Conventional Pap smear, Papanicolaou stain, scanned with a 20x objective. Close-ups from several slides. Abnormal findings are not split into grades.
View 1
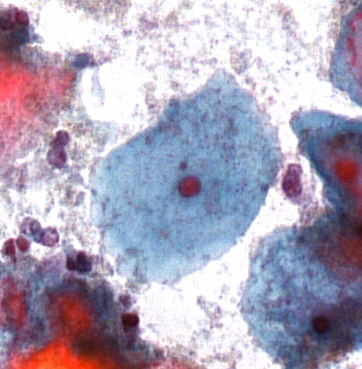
Interpretation: negative for intraepithelial lesion or malignancy (NILM).
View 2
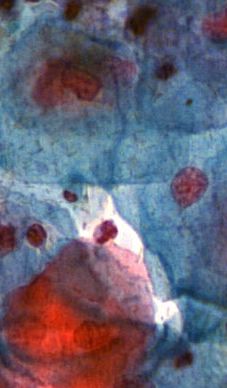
Classified as negative for intraepithelial lesion or malignancy (NILM).
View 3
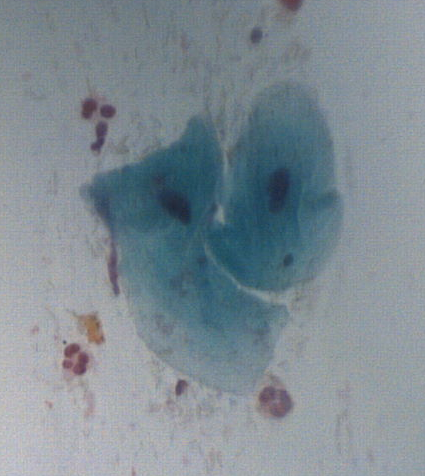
Classified as negative for intraepithelial lesion or malignancy (NILM).
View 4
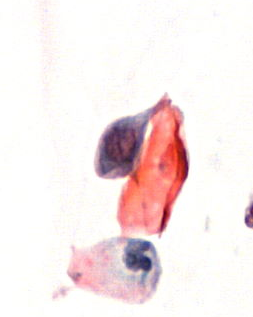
Classified as negative for intraepithelial lesion or malignancy (NILM).